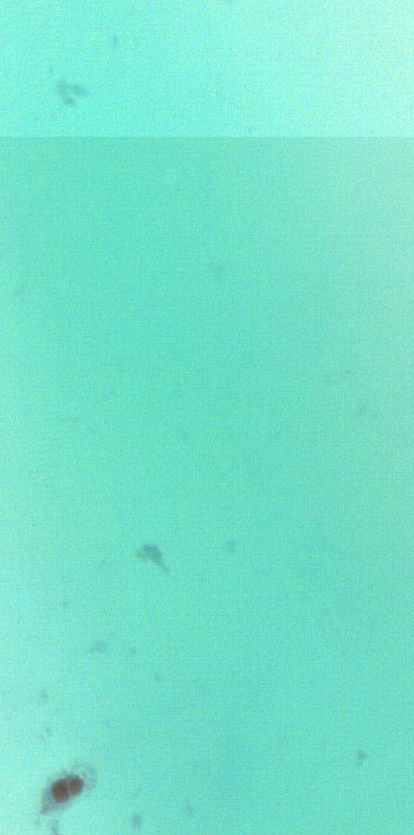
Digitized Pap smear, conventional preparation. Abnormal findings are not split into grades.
Unsuitable for assessment.